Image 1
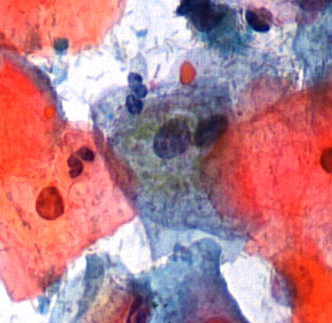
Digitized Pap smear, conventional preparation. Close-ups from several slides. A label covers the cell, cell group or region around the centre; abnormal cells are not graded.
Screening result: normal, NILM
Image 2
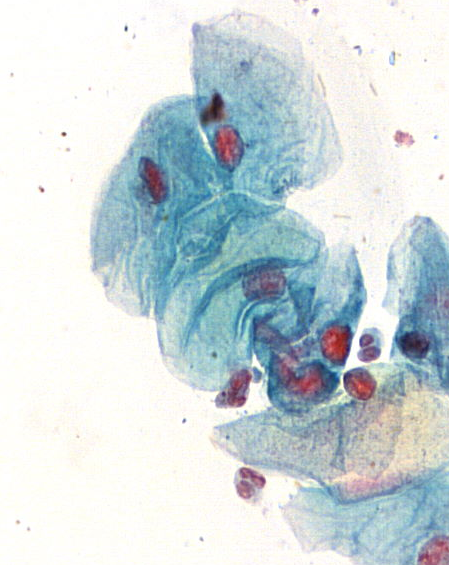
Screening result: normal, NILM
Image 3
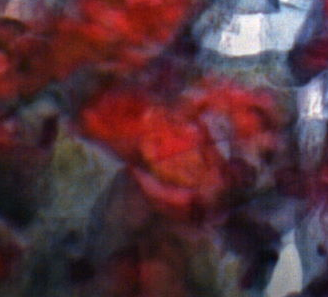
Screening result: not interpretable